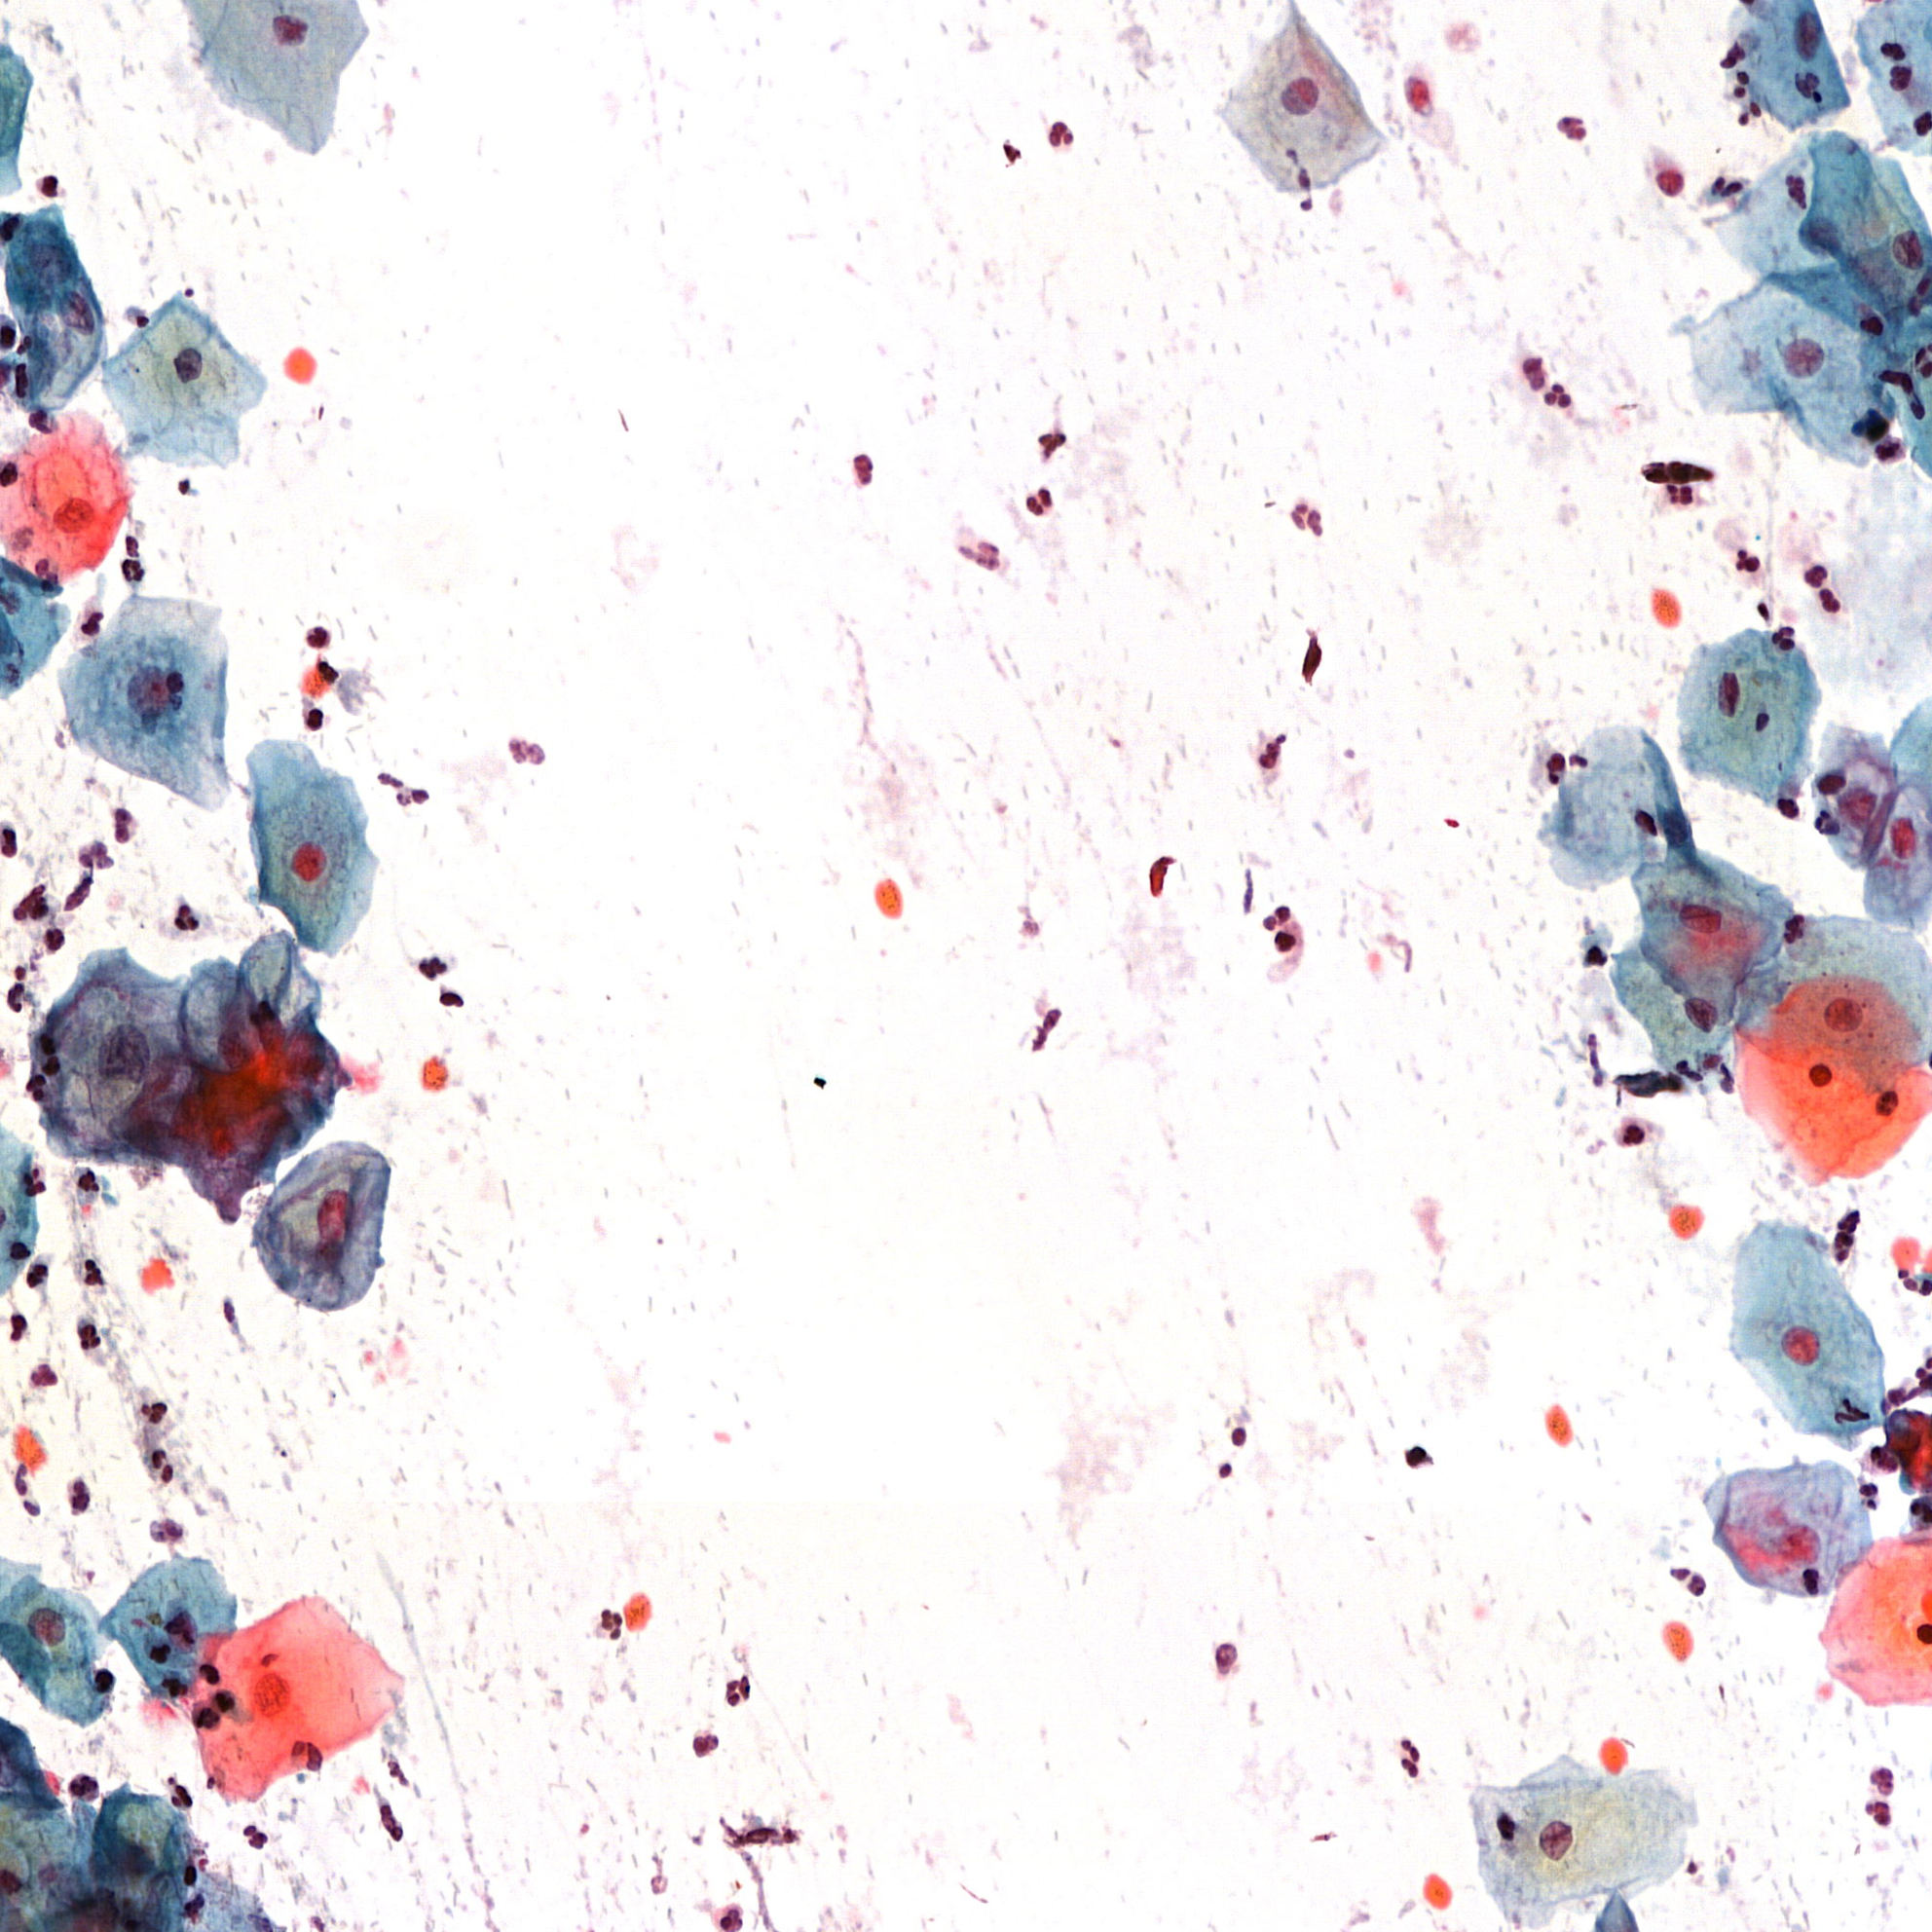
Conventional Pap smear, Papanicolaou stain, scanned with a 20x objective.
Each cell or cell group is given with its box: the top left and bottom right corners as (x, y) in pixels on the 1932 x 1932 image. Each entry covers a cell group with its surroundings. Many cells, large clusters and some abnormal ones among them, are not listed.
Epithelial cell abnormality at (0, 859), (433, 1250)